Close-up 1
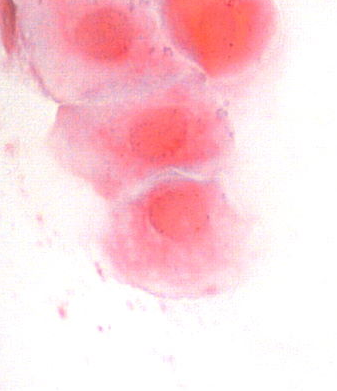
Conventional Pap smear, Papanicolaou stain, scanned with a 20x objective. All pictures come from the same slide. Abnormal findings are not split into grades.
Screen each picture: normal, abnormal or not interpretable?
Classified as abnormal cells (epithelial cell abnormality).
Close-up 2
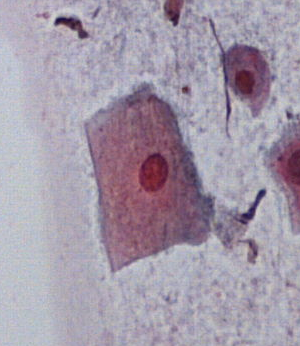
No epithelial abnormality (NILM).
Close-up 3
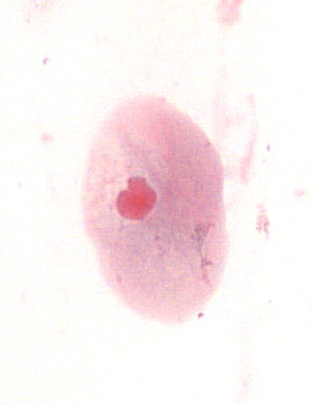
Seen here: abnormal cells (epithelial cell abnormality).
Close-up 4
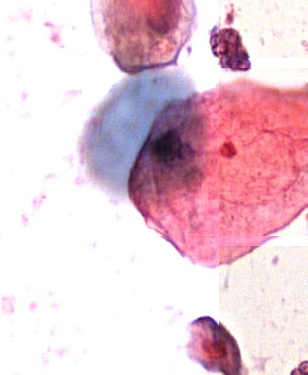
No epithelial abnormality (NILM).